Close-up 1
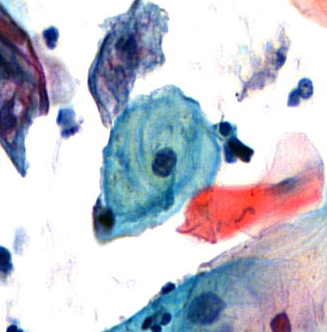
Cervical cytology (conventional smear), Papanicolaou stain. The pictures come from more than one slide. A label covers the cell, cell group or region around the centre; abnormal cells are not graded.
Interpretation: no epithelial abnormality (NILM).
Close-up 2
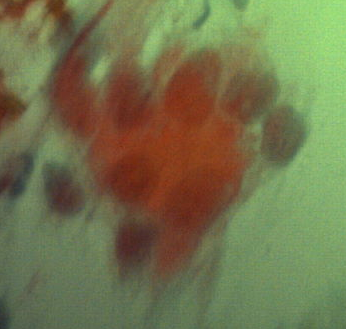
Classified as not interpretable.
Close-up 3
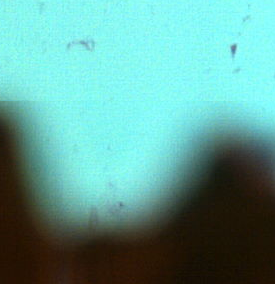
Seen here: not interpretable.
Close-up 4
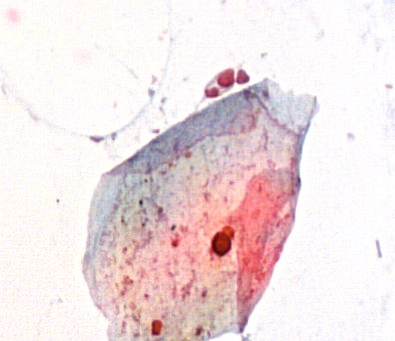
Classified as no epithelial abnormality (NILM).